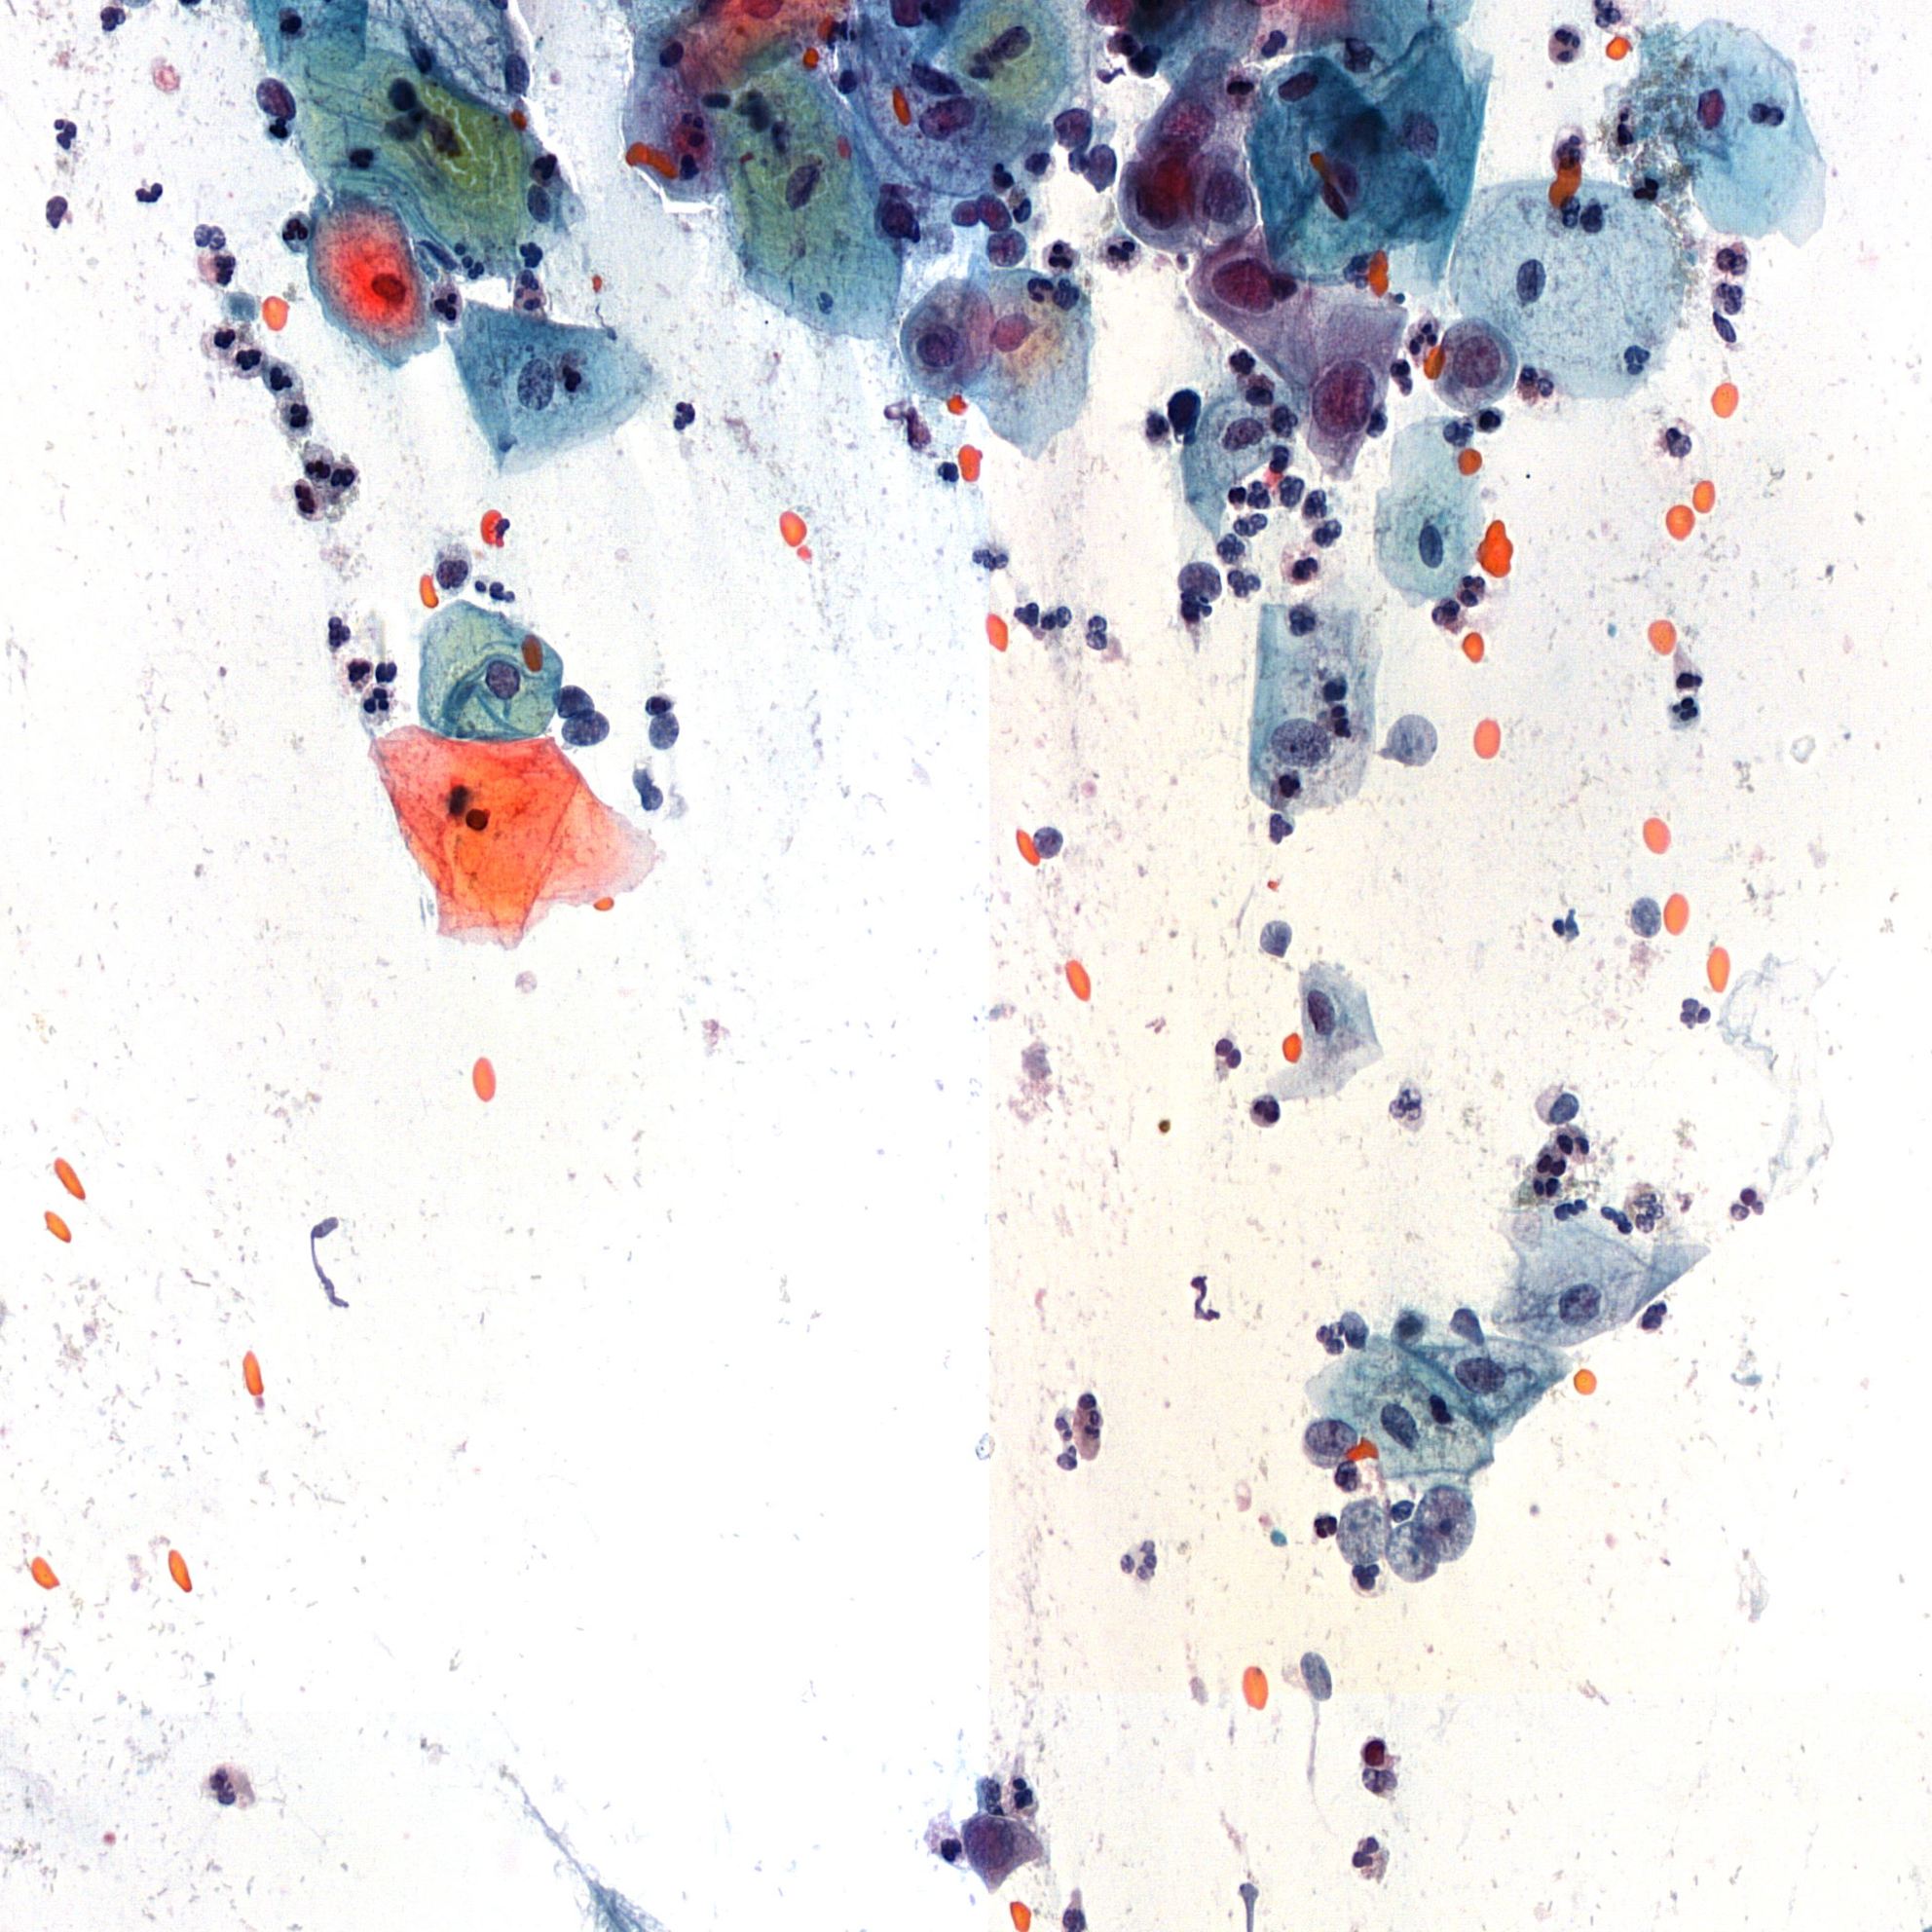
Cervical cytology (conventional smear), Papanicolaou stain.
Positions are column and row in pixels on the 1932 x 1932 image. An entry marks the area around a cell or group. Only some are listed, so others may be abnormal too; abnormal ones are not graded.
Epithelial cell abnormality at column 1196, row 60
Normal cells (NILM) at column 694, row 112
Normal cells (NILM) at column 1726, row 167
Normal cells (NILM) at column 991, row 351
Epithelial cell abnormality at column 555, row 384
Normal cells (NILM) at column 1309, row 679
Normal cells (NILM) at column 510, row 771
Normal cells (NILM) at column 1581, row 1285
Epithelial cell abnormality at column 1393, row 1532